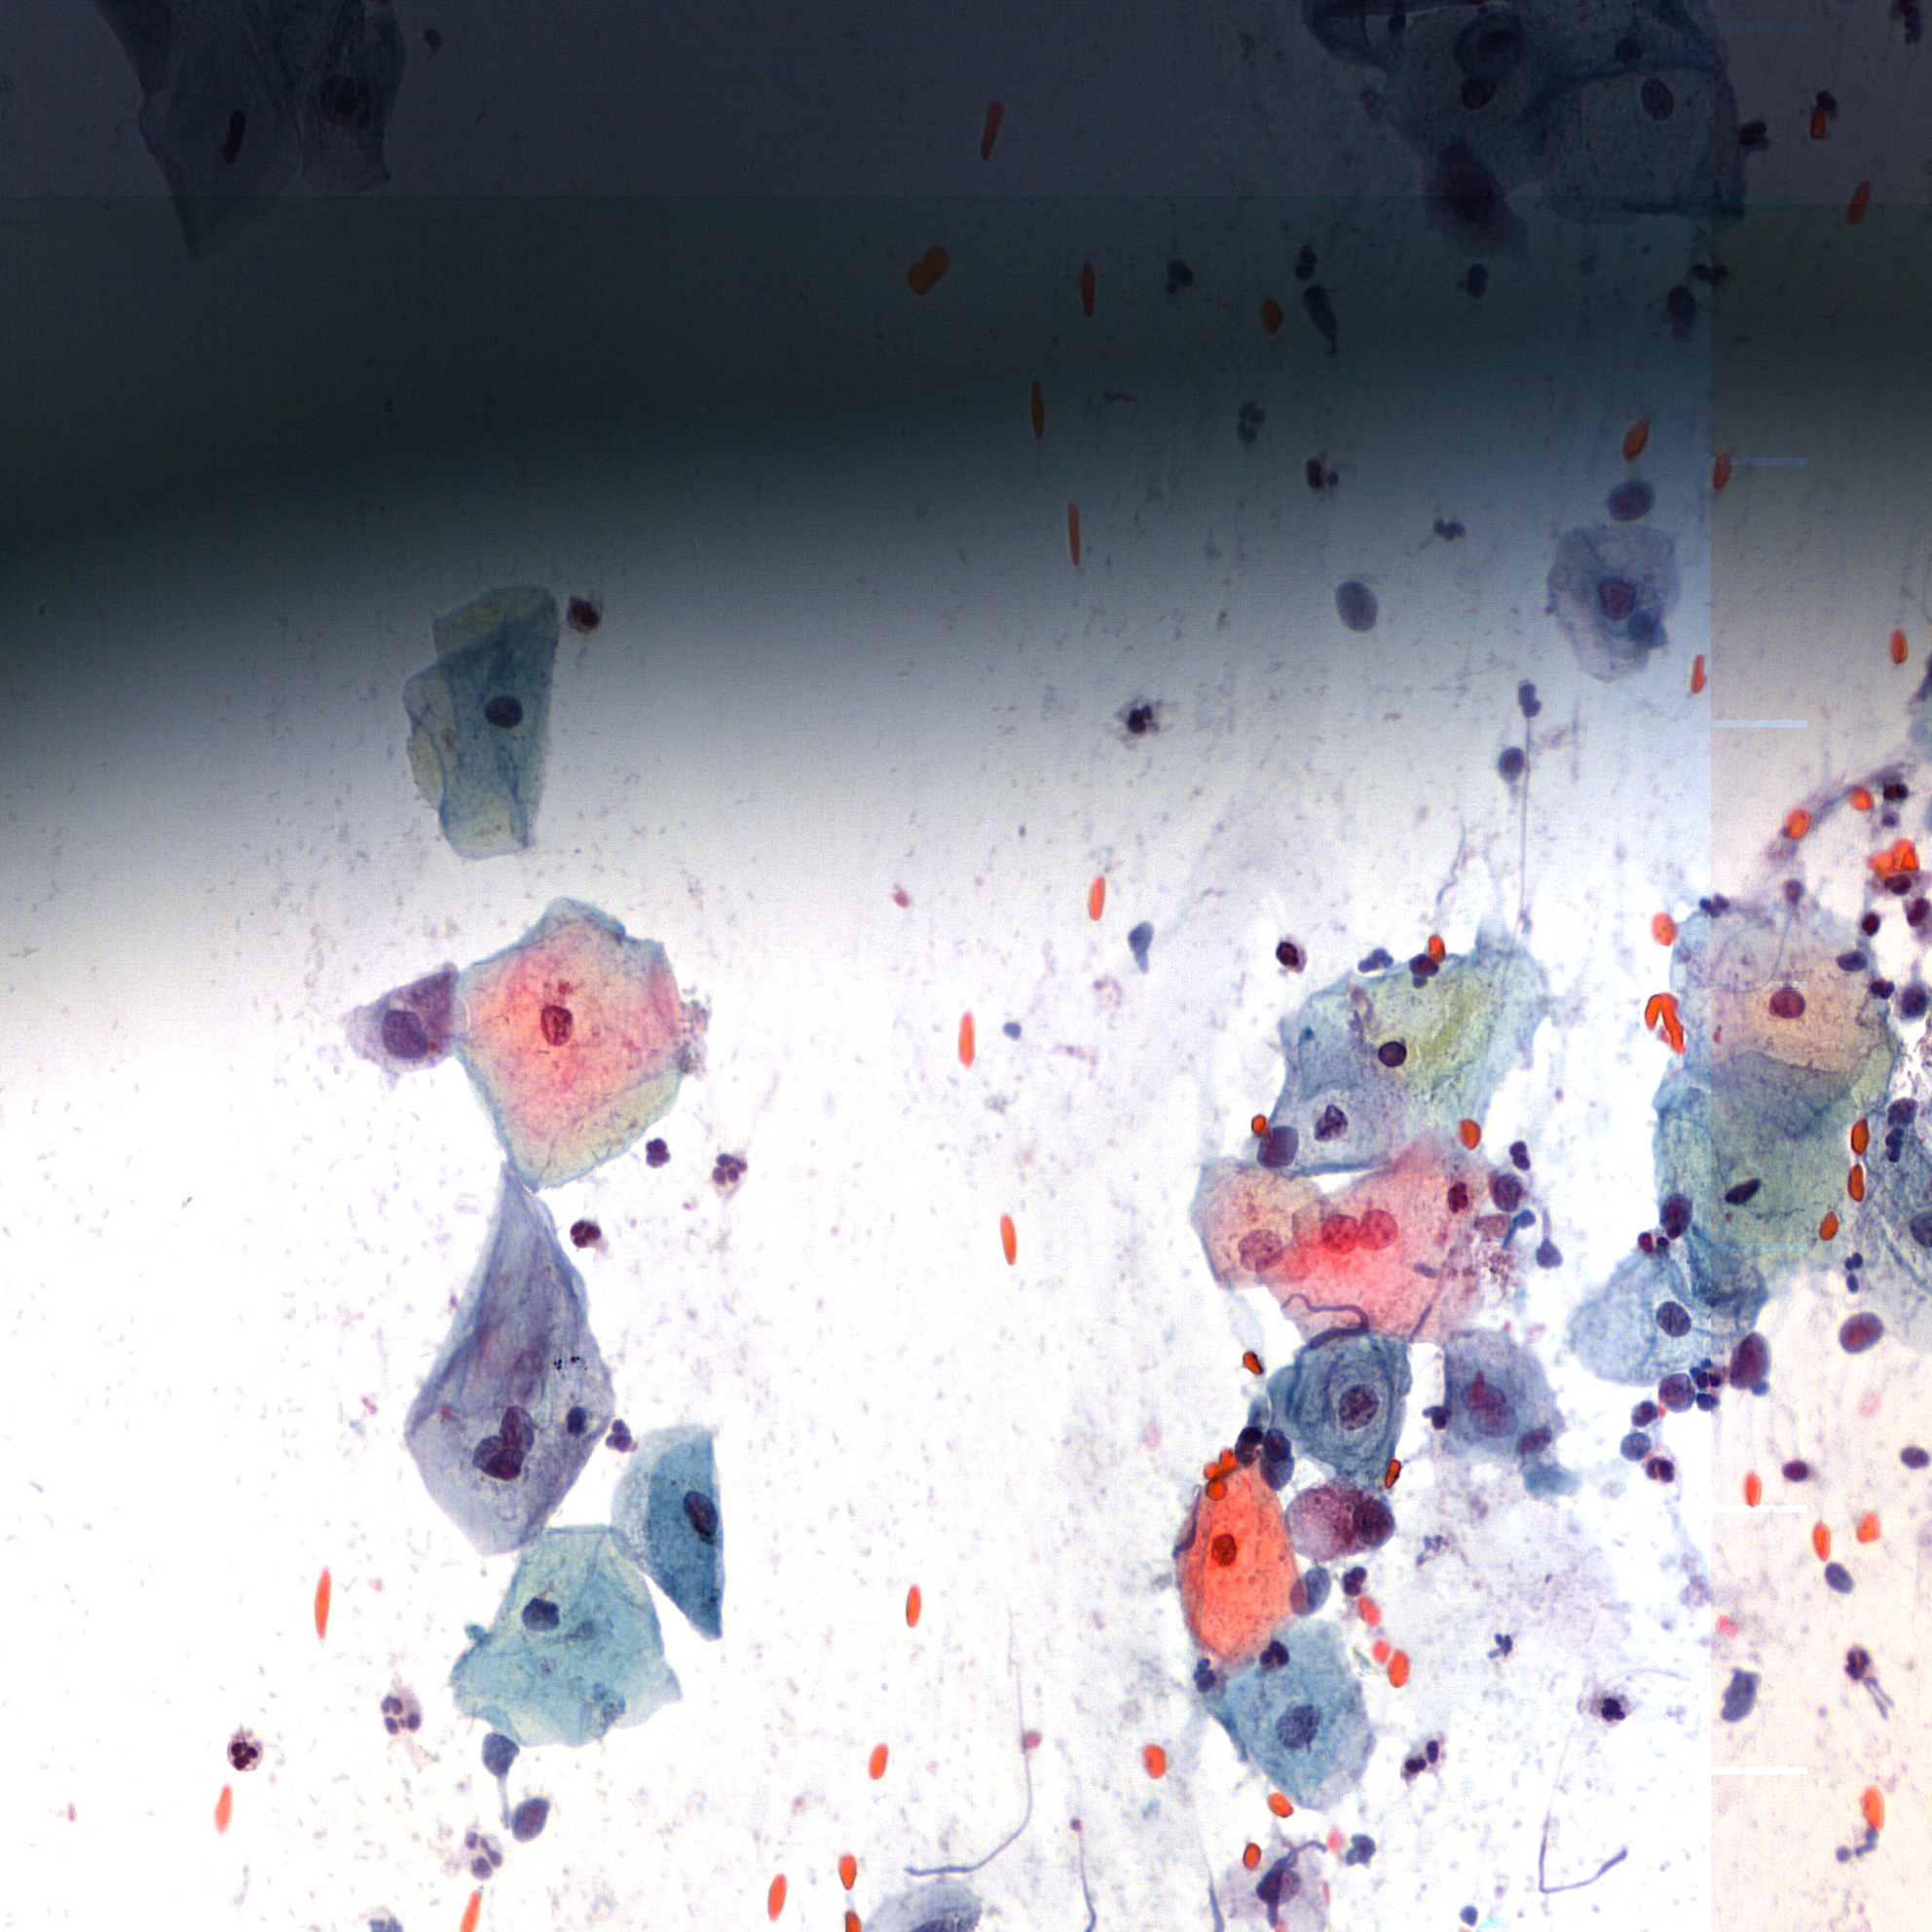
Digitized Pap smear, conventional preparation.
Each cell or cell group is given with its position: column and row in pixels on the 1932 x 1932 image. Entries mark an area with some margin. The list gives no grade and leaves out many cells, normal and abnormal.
Abnormal cells (epithelial cell abnormality): column 1497, row 1398
Negative for intraepithelial lesion or malignancy (NILM): column 501, row 707; column 674, row 1521; column 1270, row 1624